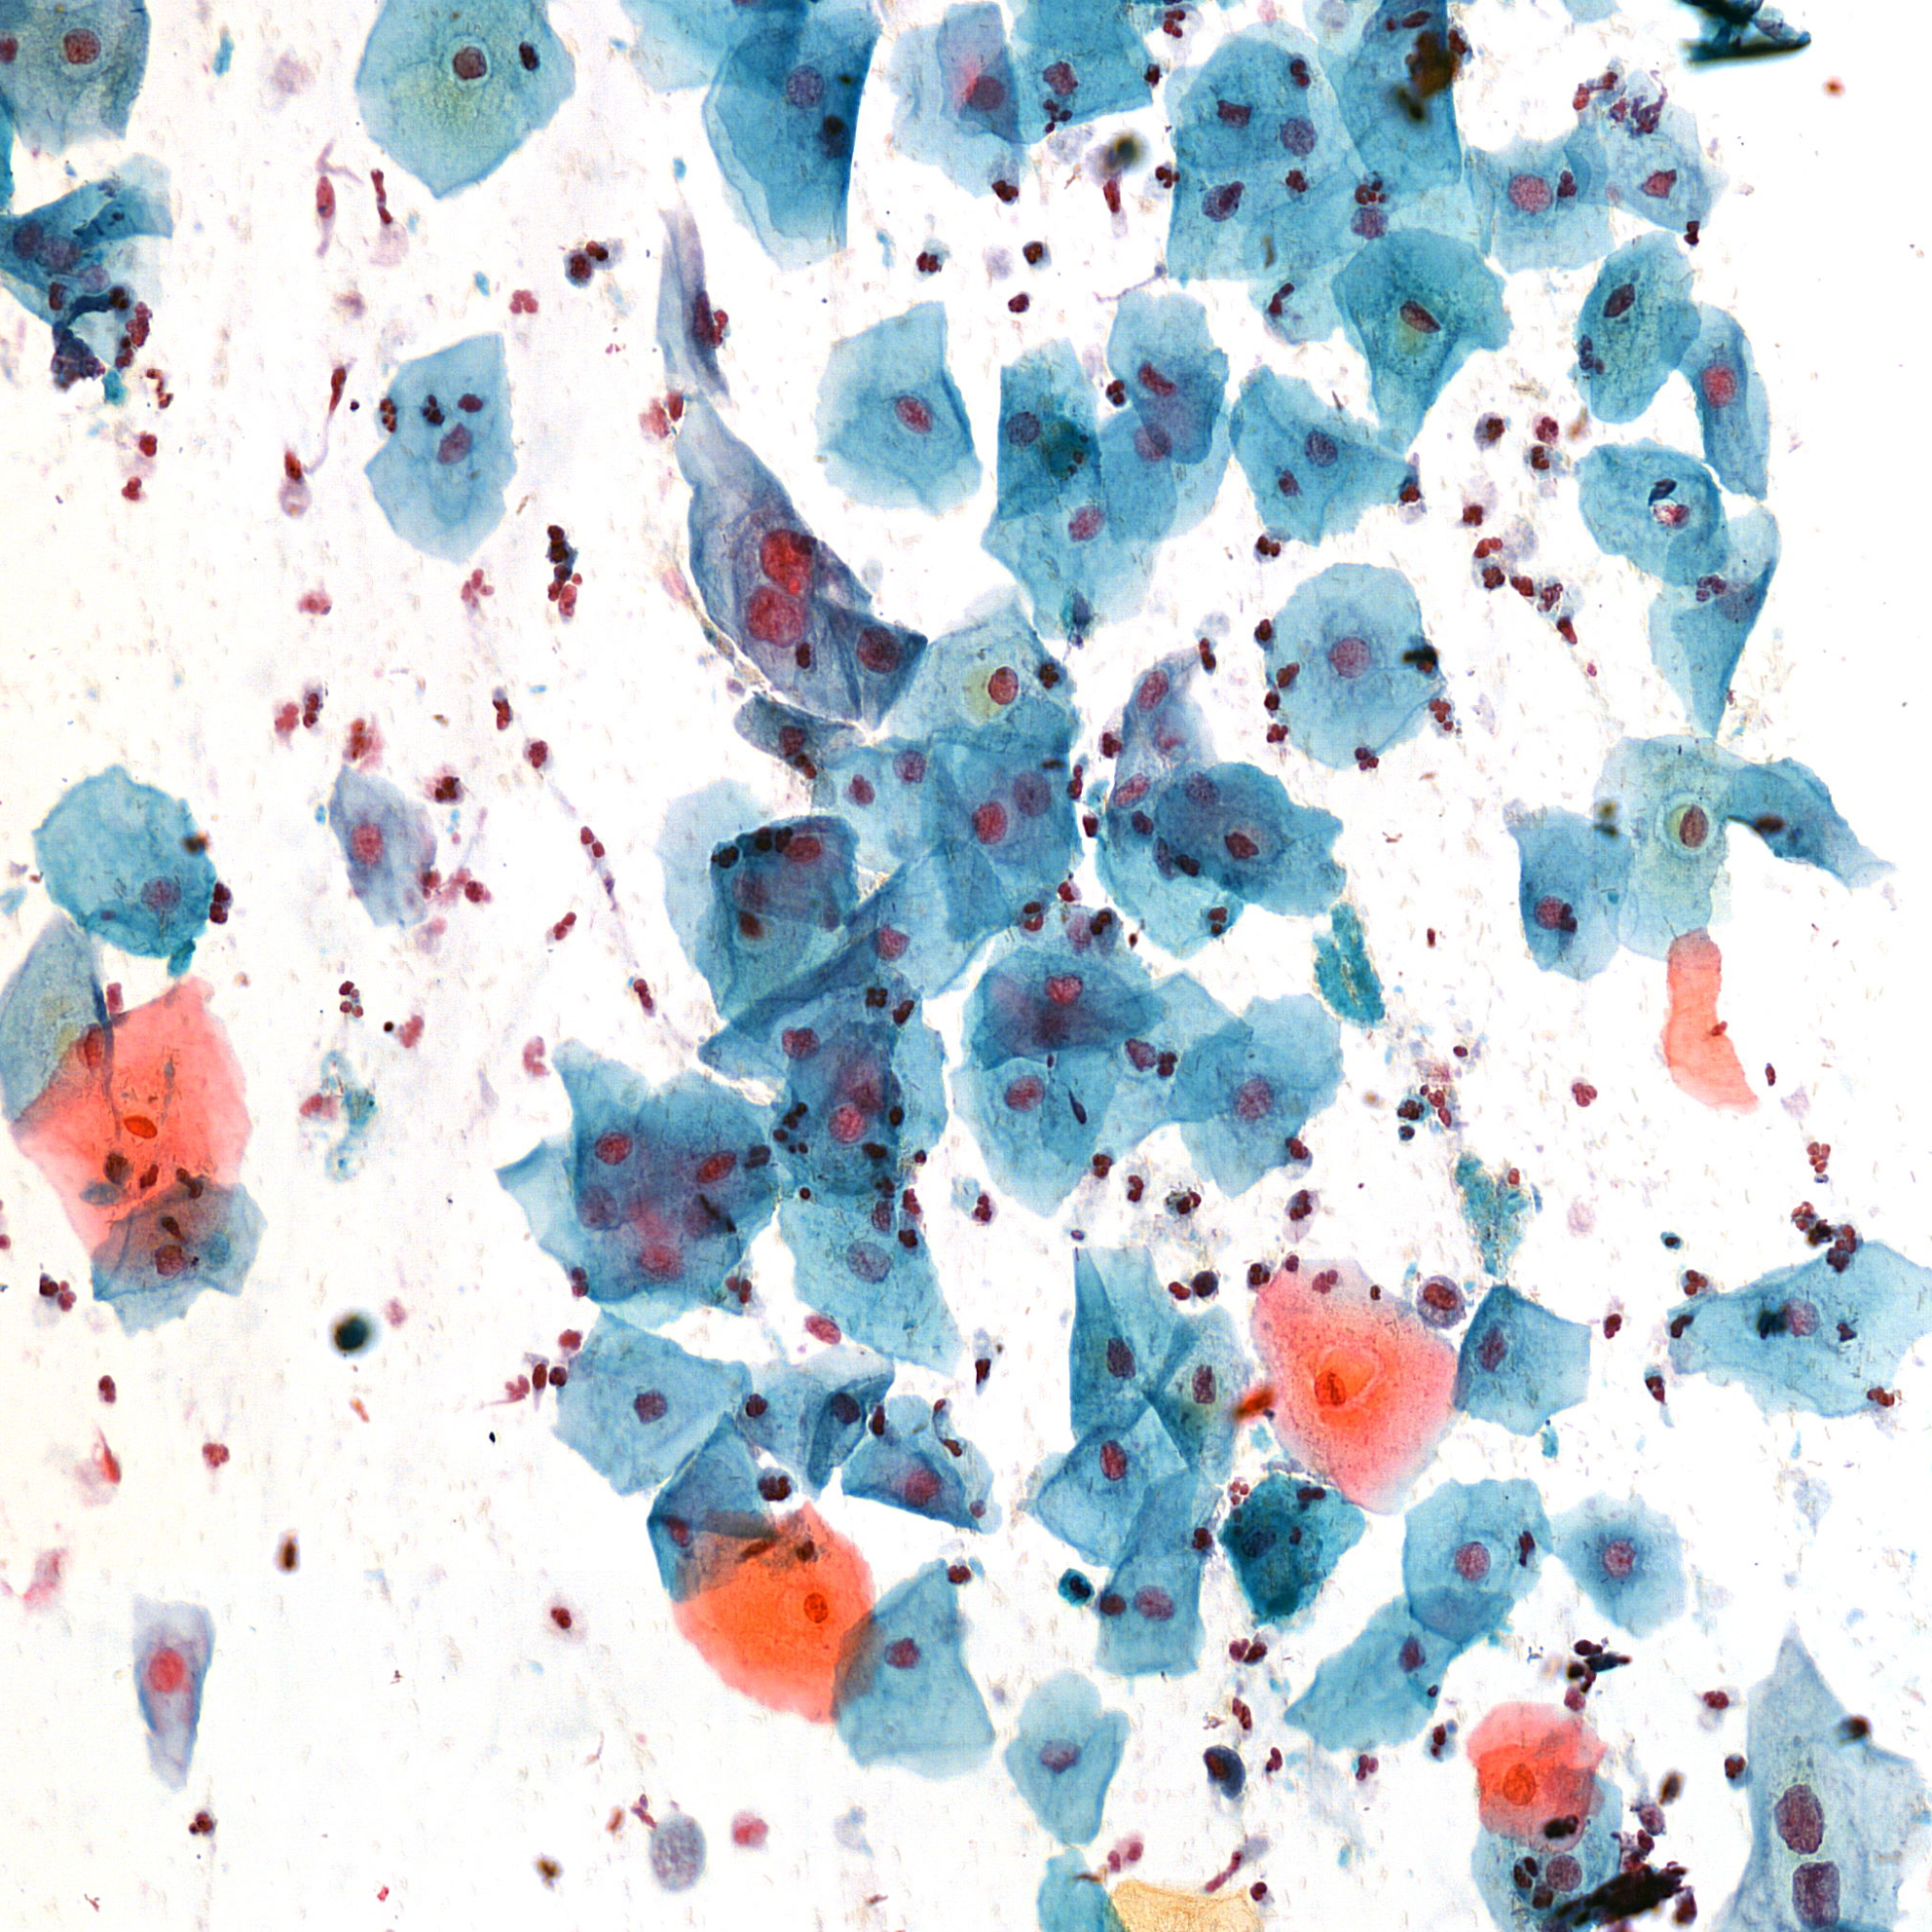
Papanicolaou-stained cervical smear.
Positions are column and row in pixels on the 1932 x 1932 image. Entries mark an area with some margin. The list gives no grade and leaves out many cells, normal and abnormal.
- column 1028, row 116: normal, NILM
- column 462, row 118: normal, NILM
- column 757, row 181: normal, NILM
- column 89, row 267: abnormal cells (epithelial cell abnormality)
- column 440, row 447: normal, NILM
- column 1347, row 665: normal, NILM
- column 1218, row 821: normal, NILM
- column 393, row 848: normal, NILM
- column 147, row 861: normal, NILM
- column 171, row 1167: normal, NILM
- column 1751, row 1327: normal, NILM
- column 1622, row 1568: normal, NILM
- column 1538, row 1783: normal, NILM